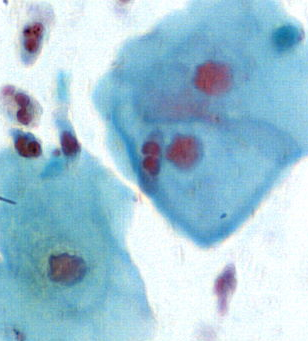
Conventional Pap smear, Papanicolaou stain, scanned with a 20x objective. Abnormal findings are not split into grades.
Read as normal, NILM.